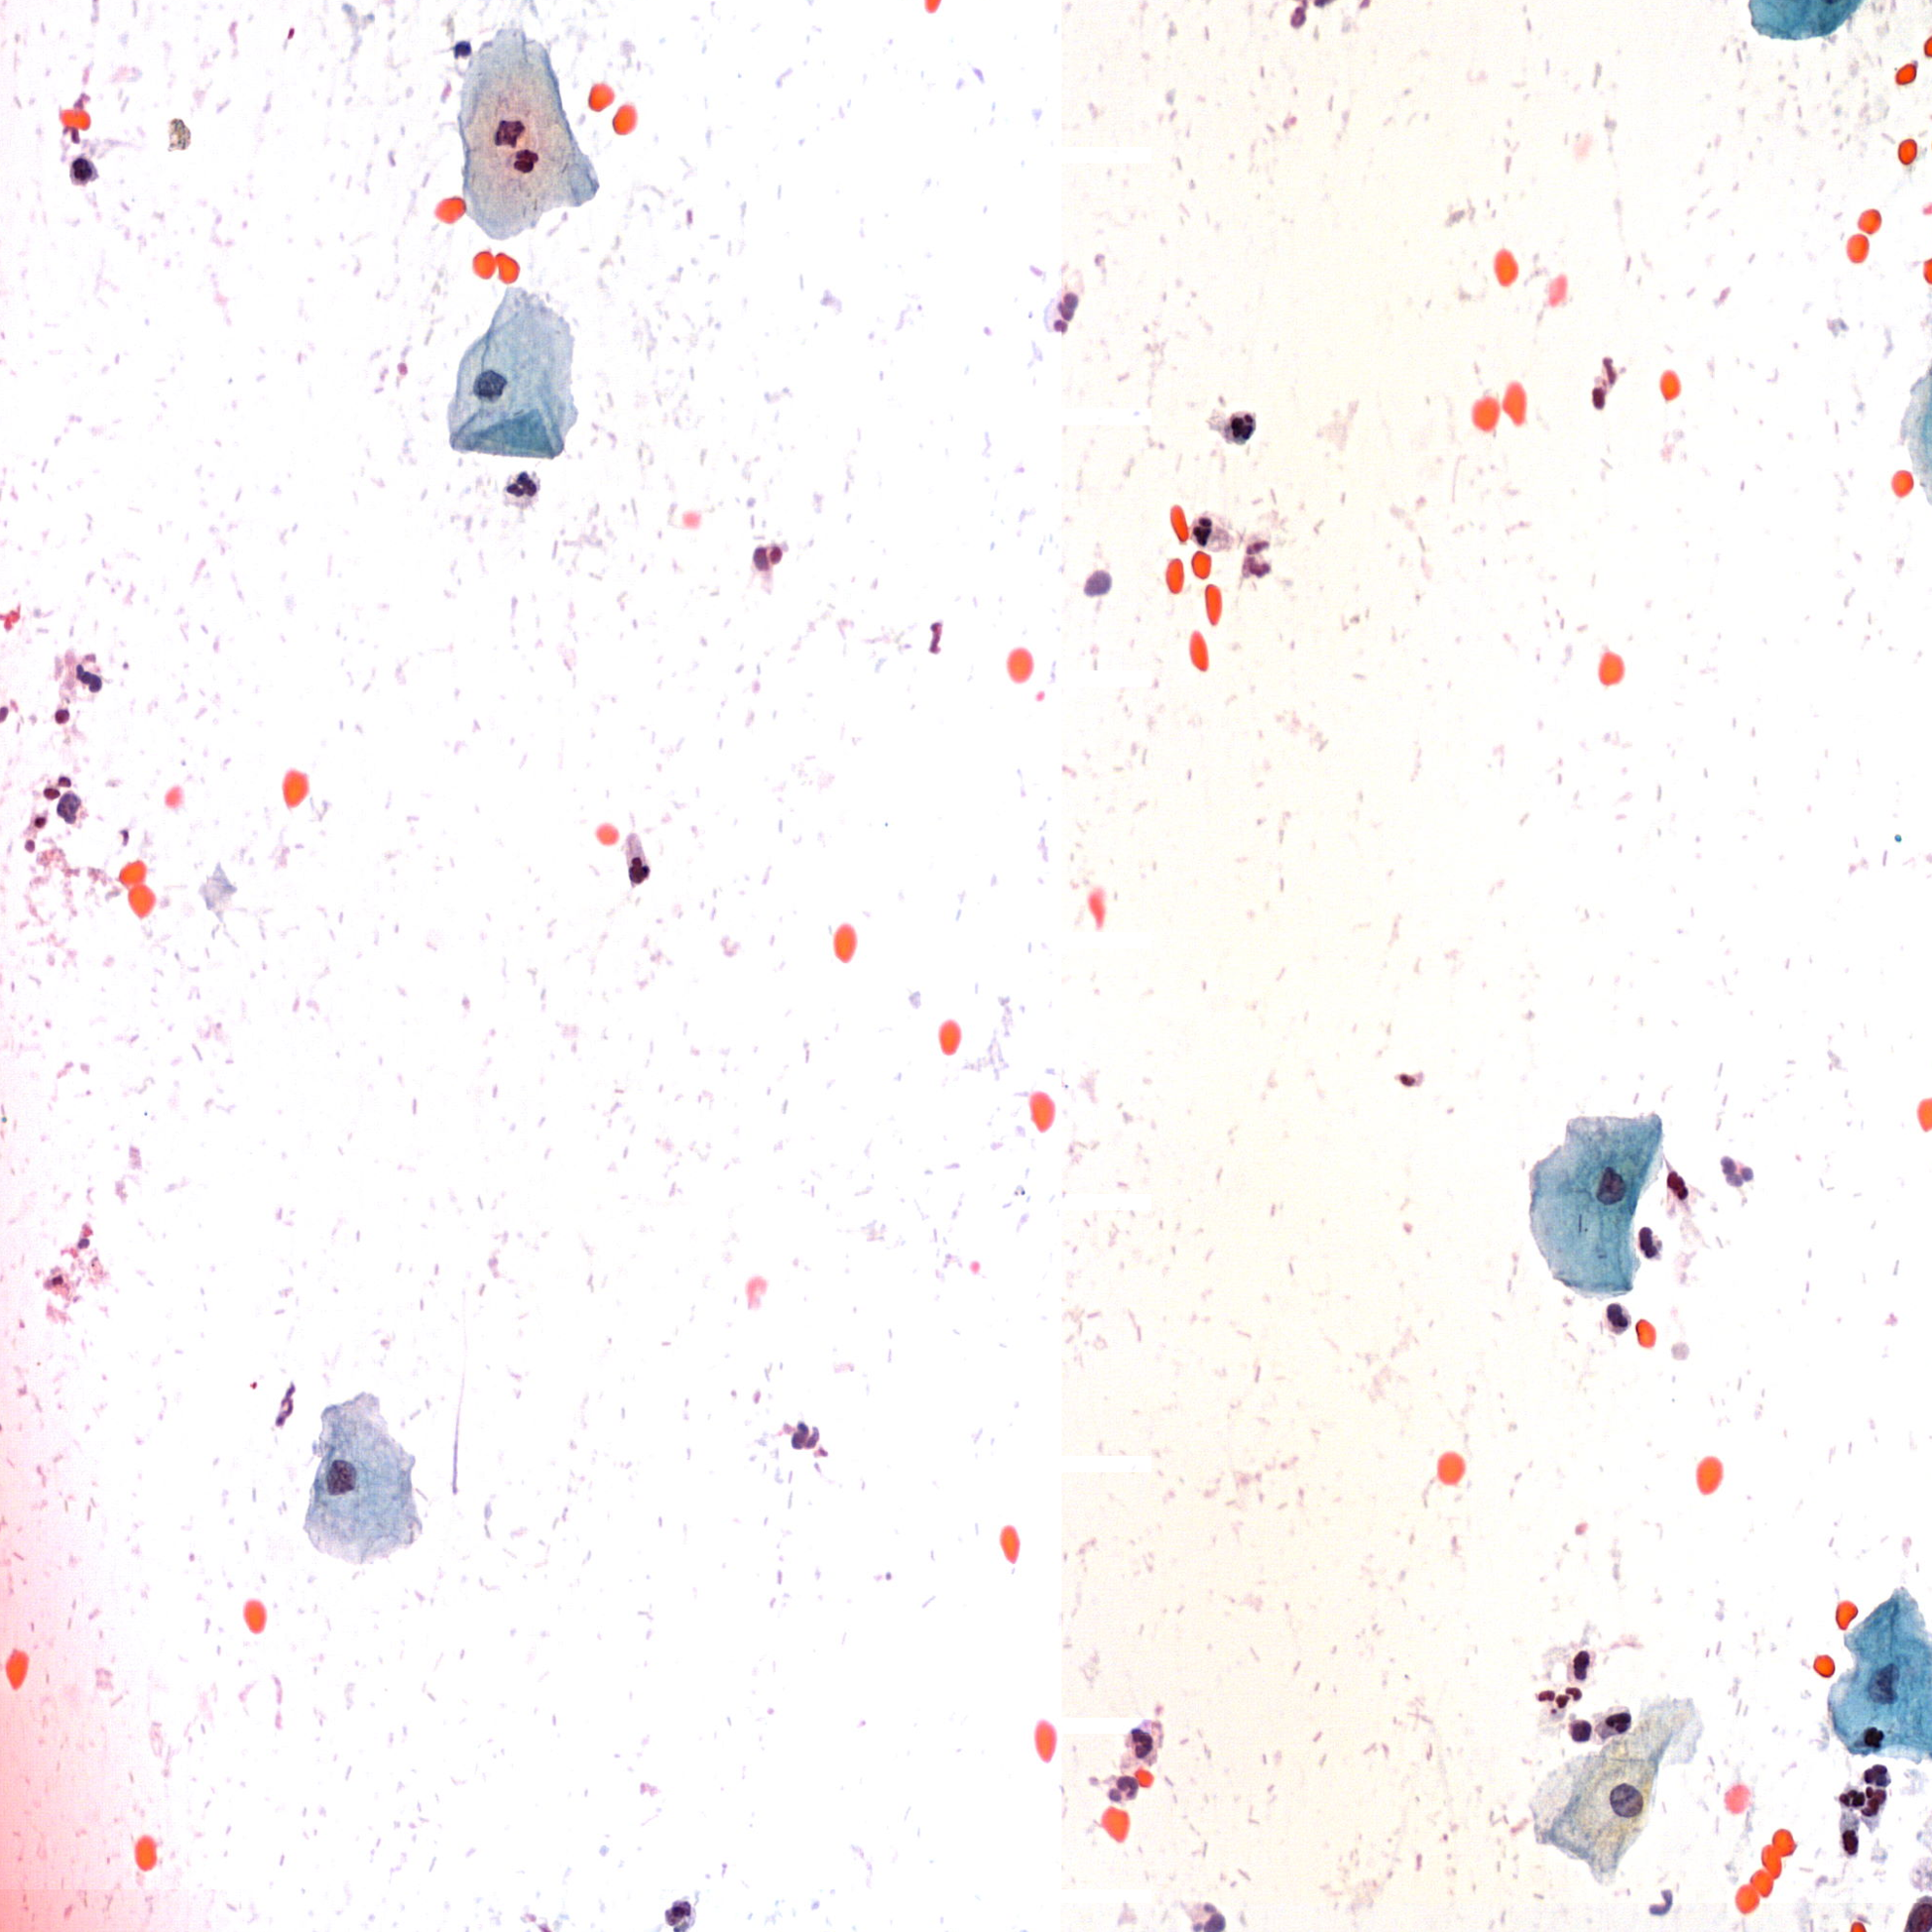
Conventional Pap smear, Papanicolaou stain, scanned with a 20x objective.
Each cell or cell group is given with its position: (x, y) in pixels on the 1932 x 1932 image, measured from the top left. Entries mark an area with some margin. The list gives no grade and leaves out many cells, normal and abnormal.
Epithelial cell abnormality: (1884, 1676)
Negative for intraepithelial lesion or malignancy (NILM): (527, 159); (513, 377); (1598, 1206); (363, 1477)